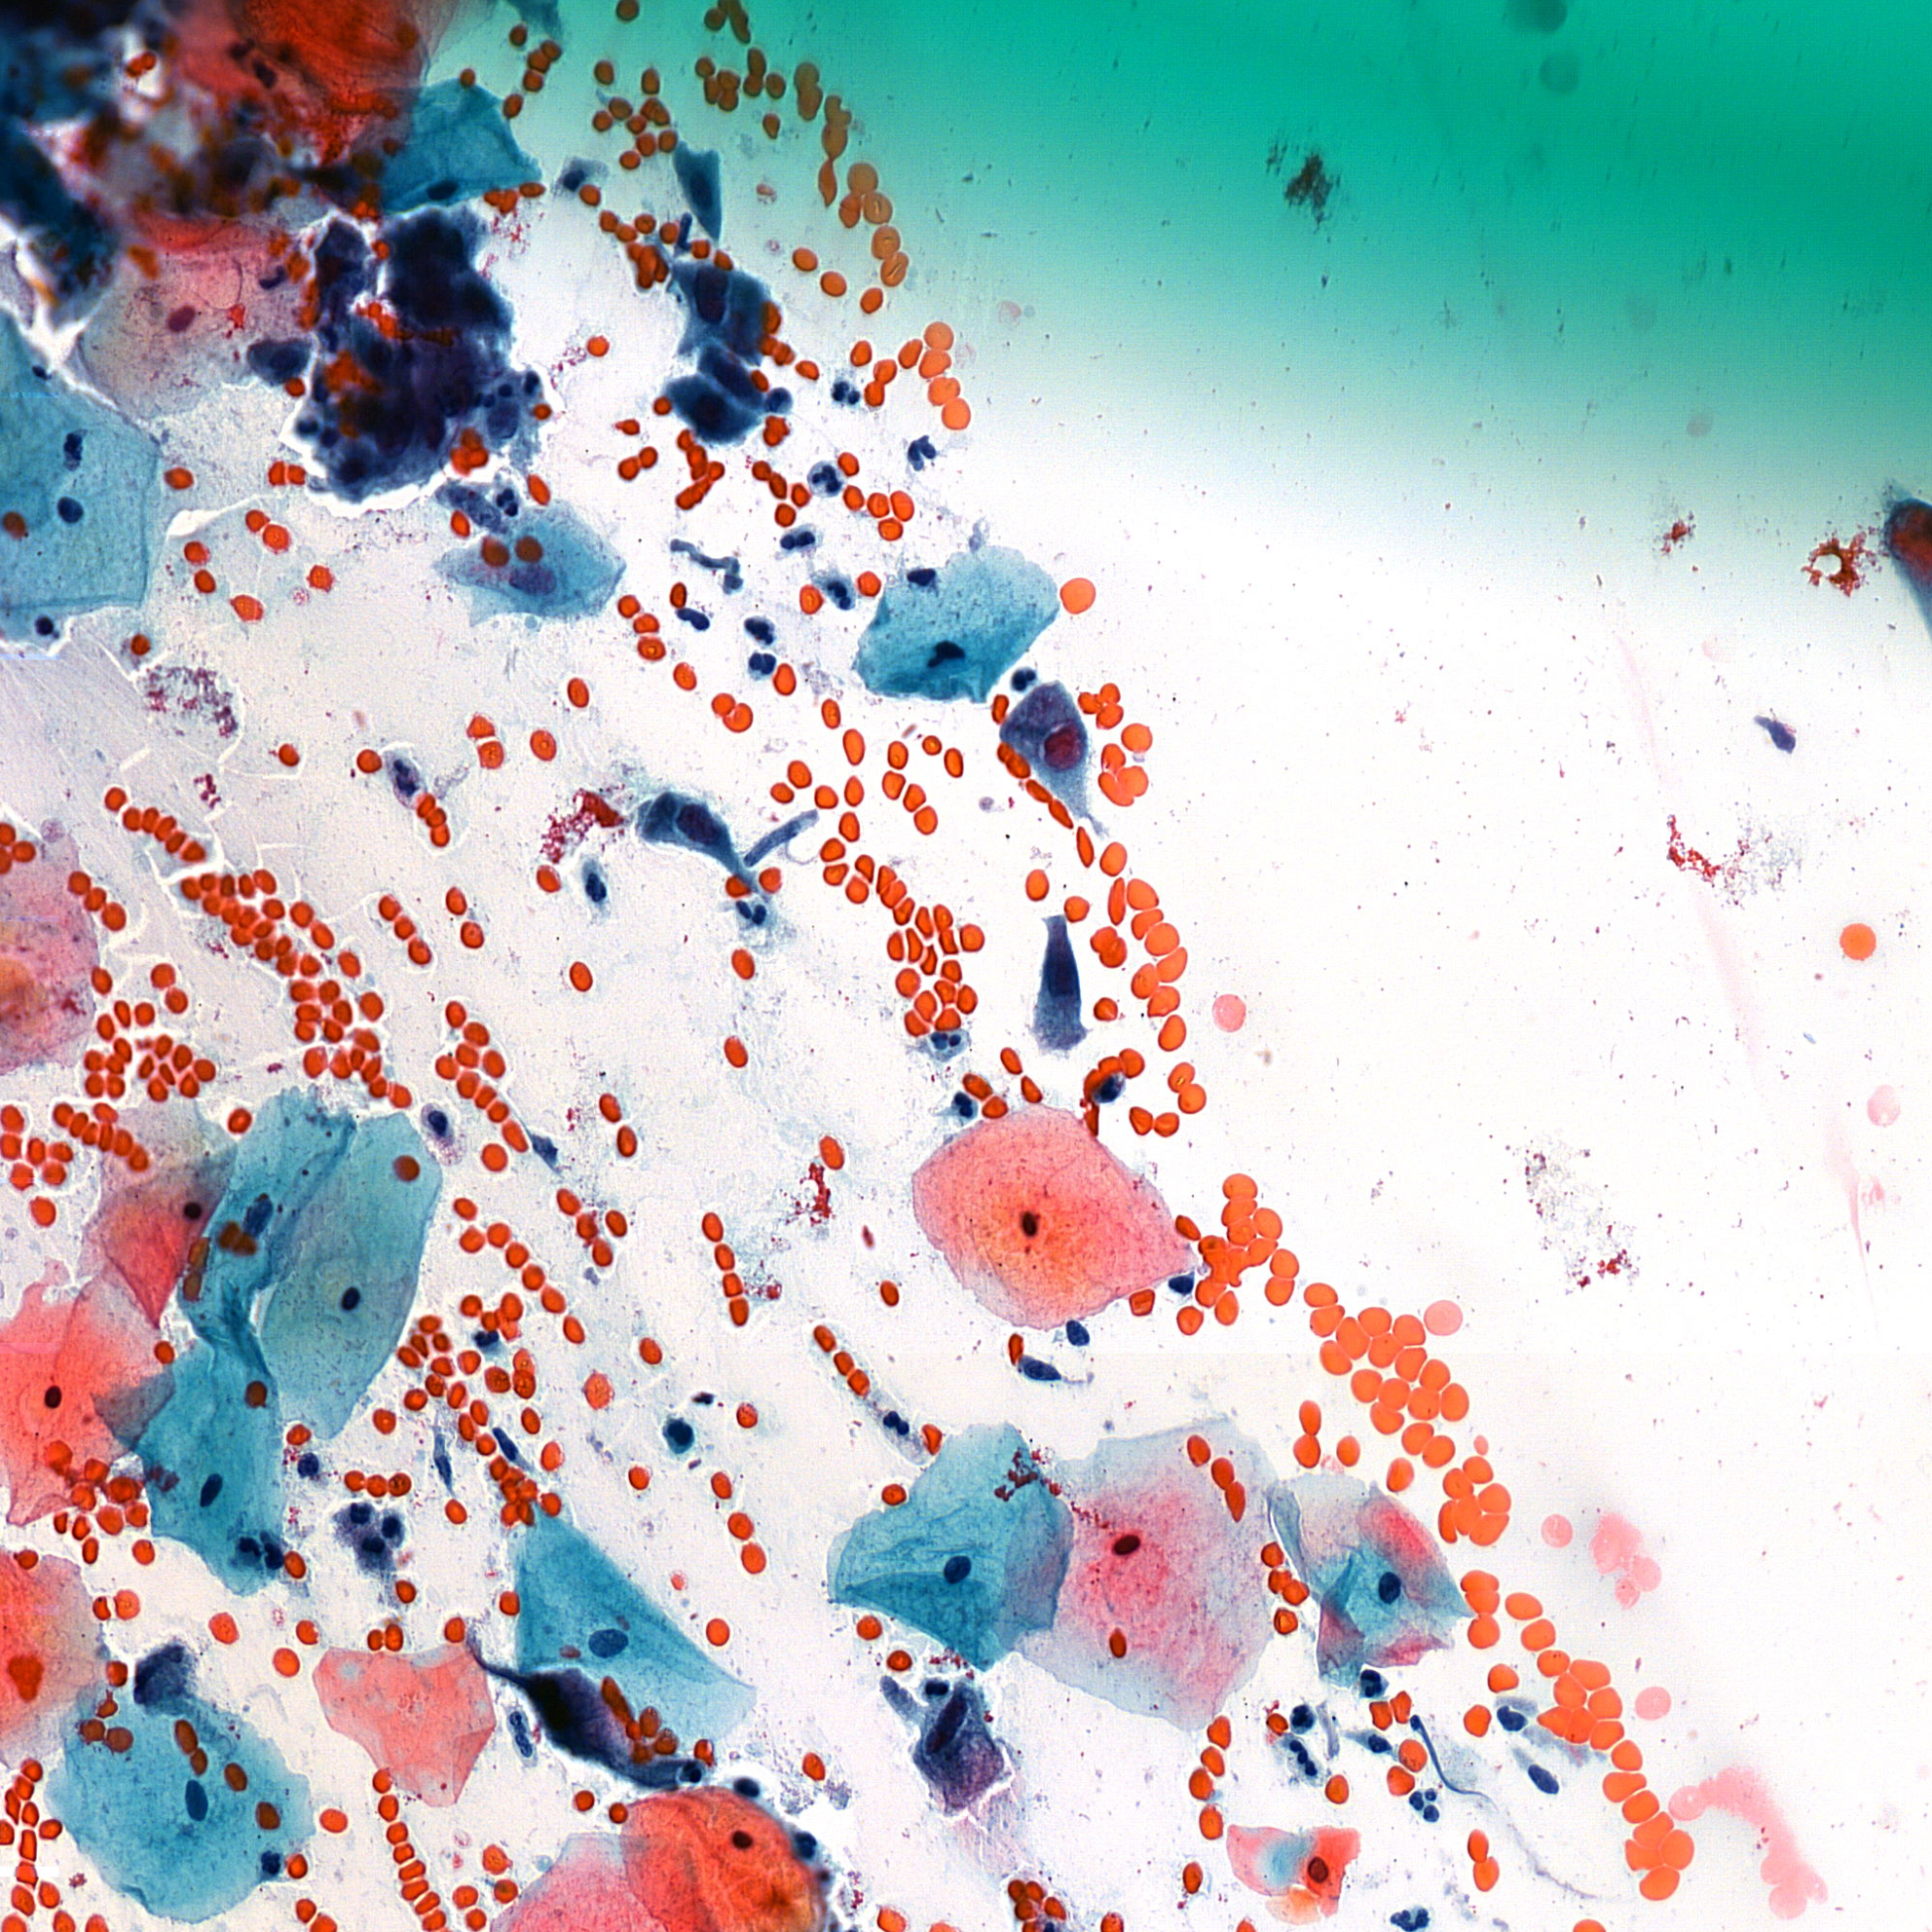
Cervical cytology (conventional smear), Papanicolaou stain.
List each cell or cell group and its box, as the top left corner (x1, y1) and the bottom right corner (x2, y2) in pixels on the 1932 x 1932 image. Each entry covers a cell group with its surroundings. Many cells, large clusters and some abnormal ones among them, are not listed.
Abnormal epithelial cells: x1=965, y1=682, x2=1187, y2=888
Normal cells (NILM): x1=514, y1=1697, x2=909, y2=1932
Not suitable for evaluation: x1=814, y1=172, x2=1083, y2=432; x1=320, y1=696, x2=548, y2=913; x1=0, y1=1743, x2=162, y2=1932